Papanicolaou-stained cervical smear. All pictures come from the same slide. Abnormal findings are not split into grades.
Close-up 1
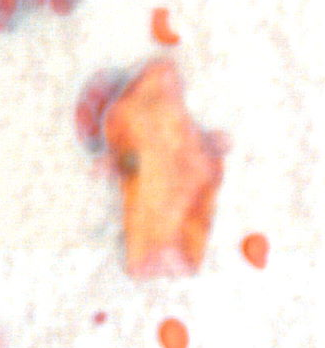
{"screening_result": "not interpretable"}
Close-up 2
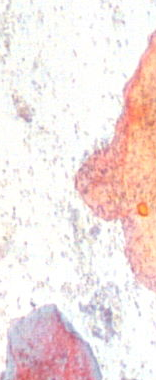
{"screening_result": "not interpretable"}
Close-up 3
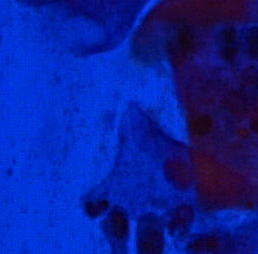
{"screening_result": "not interpretable"}
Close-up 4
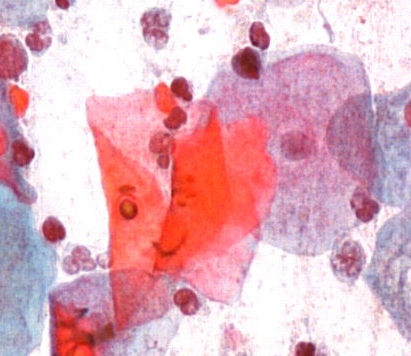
{"screening_result": "normal cells (NILM)"}